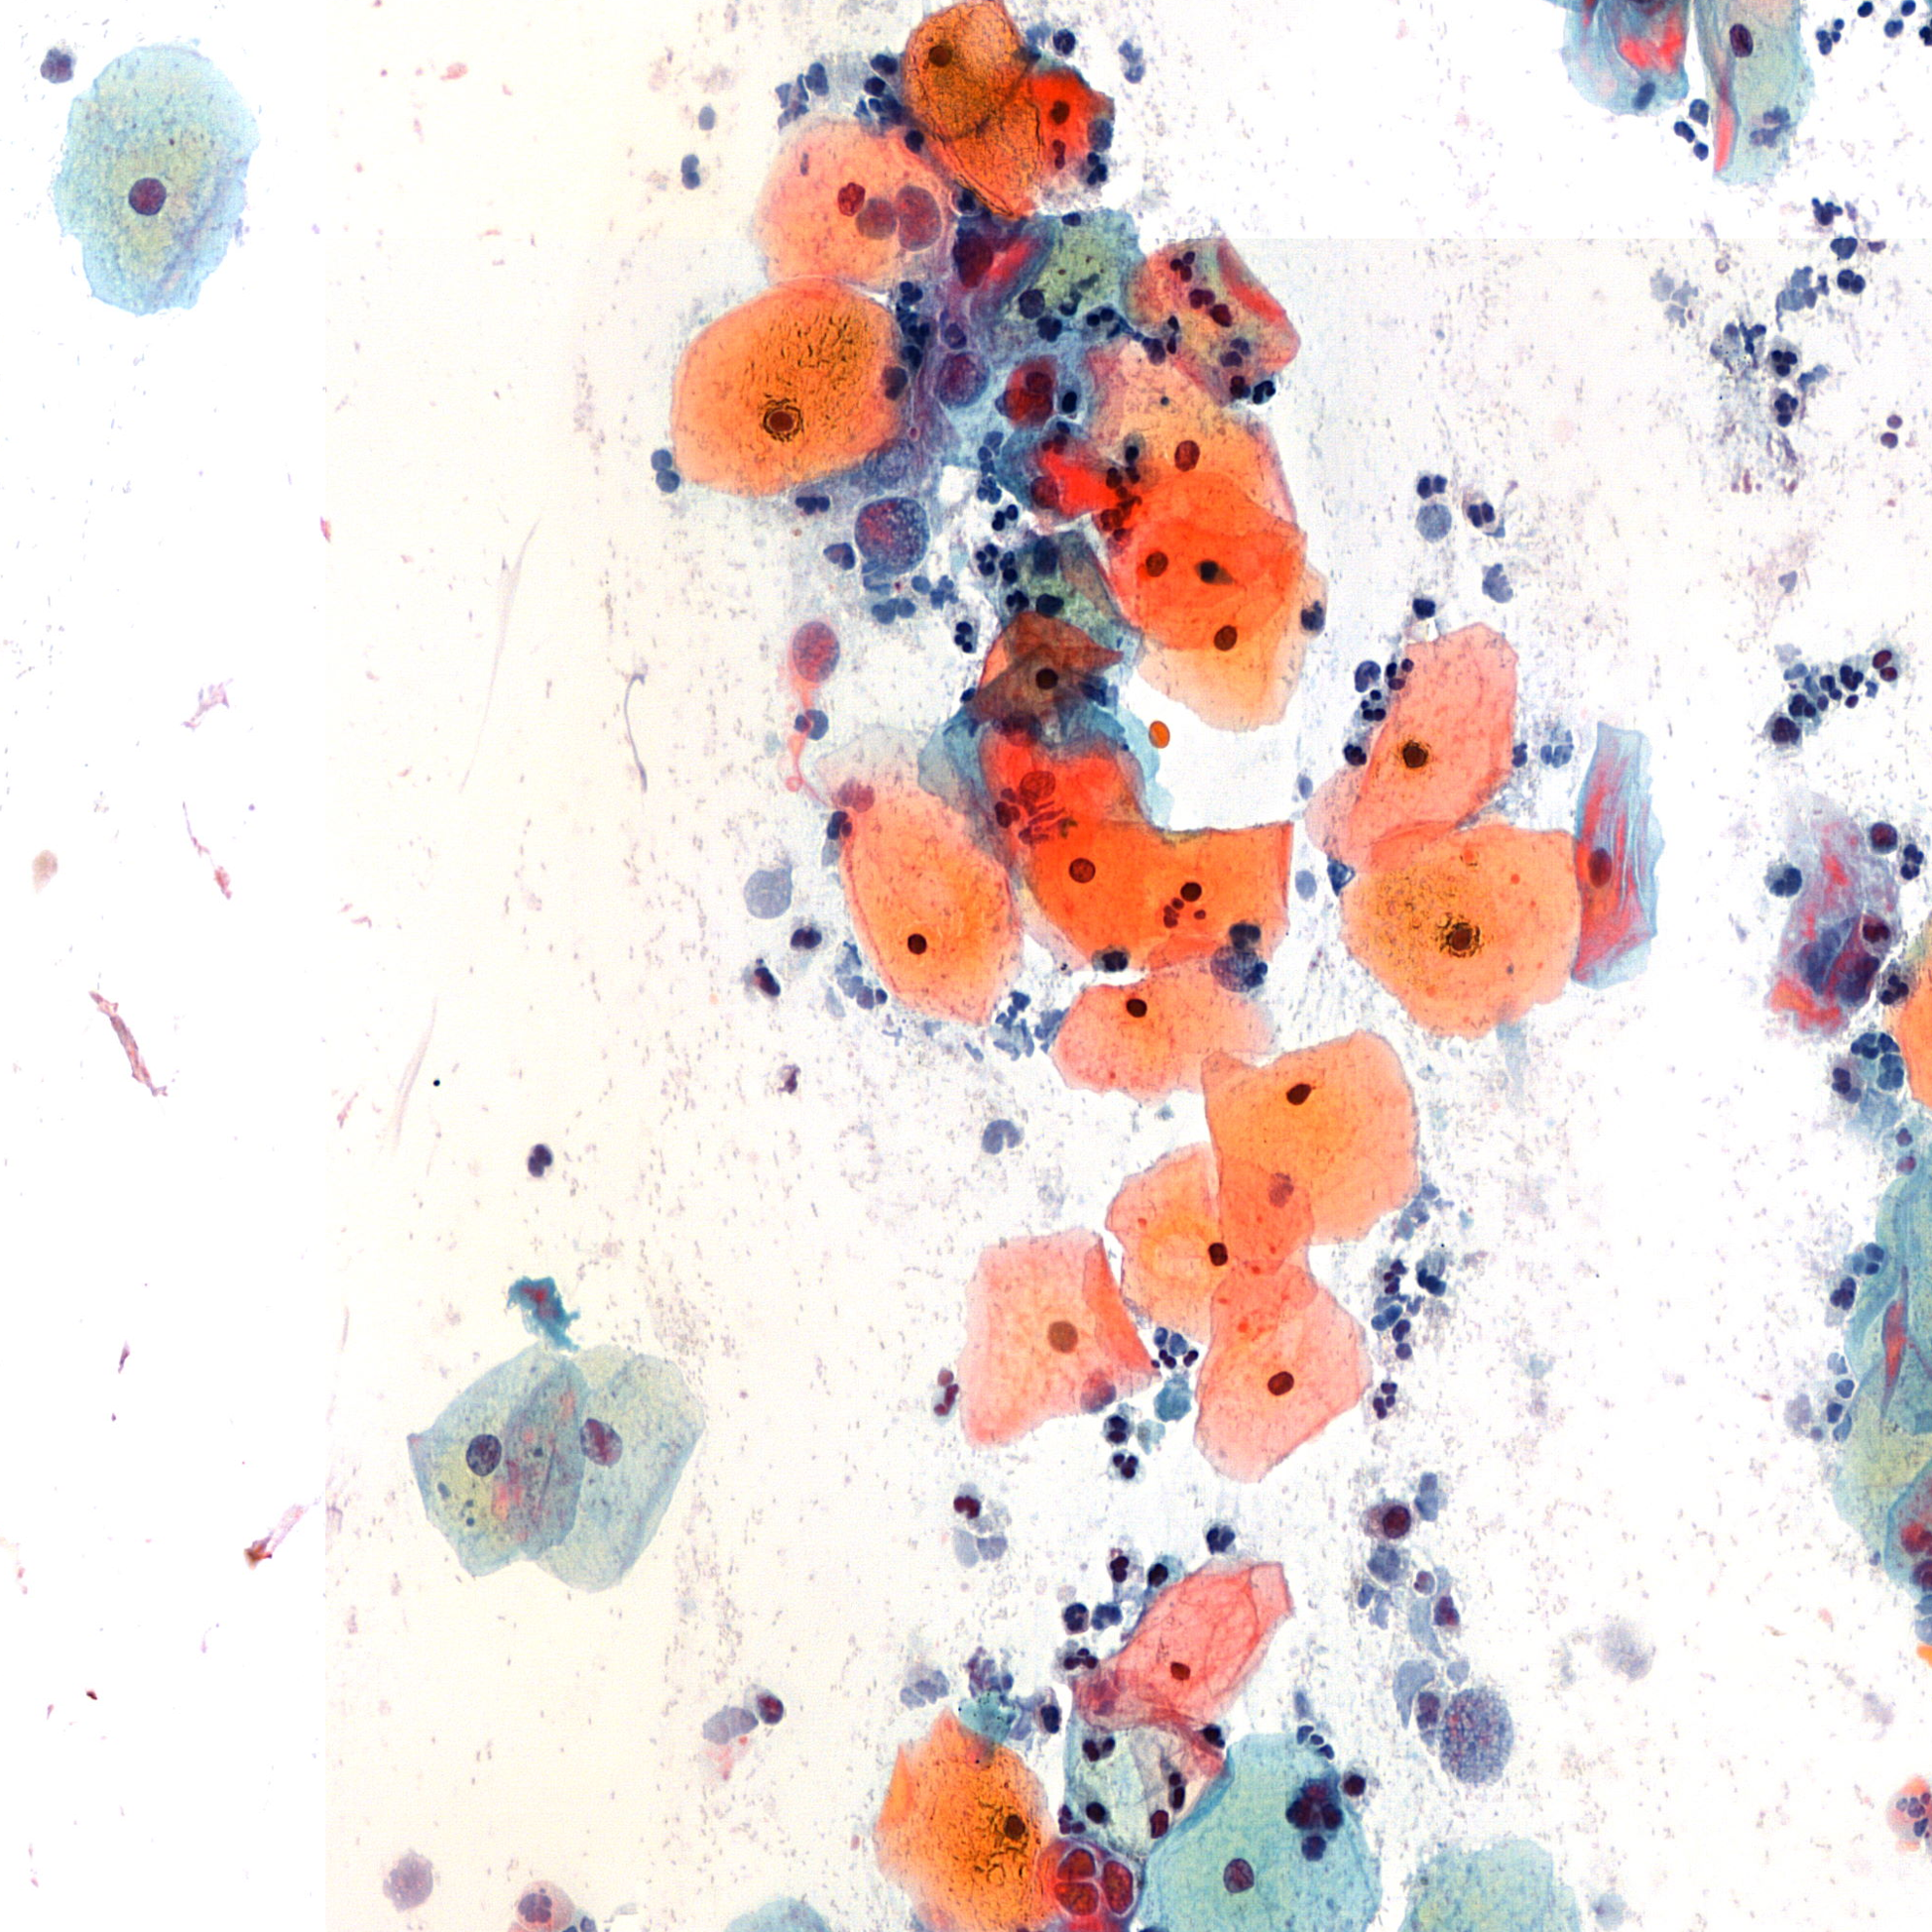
Digitized Pap smear, conventional preparation.
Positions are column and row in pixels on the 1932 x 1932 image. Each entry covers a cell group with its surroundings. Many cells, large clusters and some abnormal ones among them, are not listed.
Abnormal epithelial cells: column 1897, row 1295
No epithelial abnormality (NILM): column 173, row 201; column 548, row 1469
Not suitable for evaluation: column 1912, row 1530; column 1492, row 1892; column 788, row 1927